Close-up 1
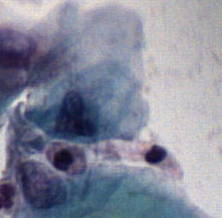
Conventional Pap smear, Papanicolaou stain, scanned with a 20x objective.
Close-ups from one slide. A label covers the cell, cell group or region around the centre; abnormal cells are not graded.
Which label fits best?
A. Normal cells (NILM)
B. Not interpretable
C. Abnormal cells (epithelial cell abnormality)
C. Abnormal cells (epithelial cell abnormality)
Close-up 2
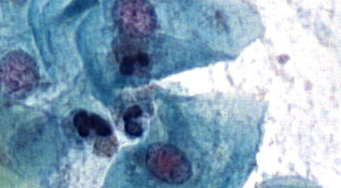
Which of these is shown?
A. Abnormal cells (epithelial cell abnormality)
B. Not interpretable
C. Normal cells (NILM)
A. Abnormal cells (epithelial cell abnormality)
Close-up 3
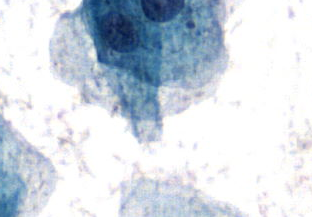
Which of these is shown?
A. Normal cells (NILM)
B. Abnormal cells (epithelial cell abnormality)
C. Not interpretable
B. Abnormal cells (epithelial cell abnormality)